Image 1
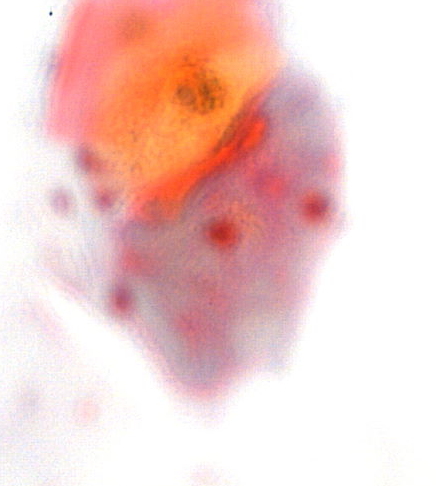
Cervical cytology (conventional smear), Papanicolaou stain.
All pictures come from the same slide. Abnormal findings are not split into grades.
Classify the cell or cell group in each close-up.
Not interpretable.
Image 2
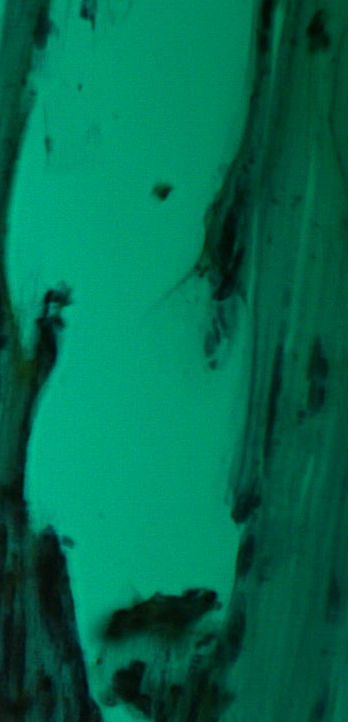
Interpretation: not interpretable.